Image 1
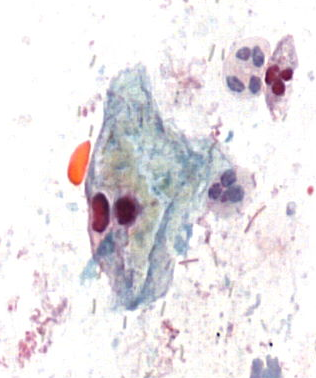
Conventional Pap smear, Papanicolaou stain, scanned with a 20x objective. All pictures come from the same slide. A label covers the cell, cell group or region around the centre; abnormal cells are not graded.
Screening result: normal cells (NILM)
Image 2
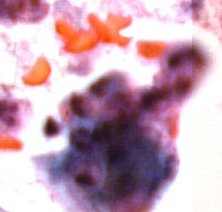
Screening result: unsuitable for assessment
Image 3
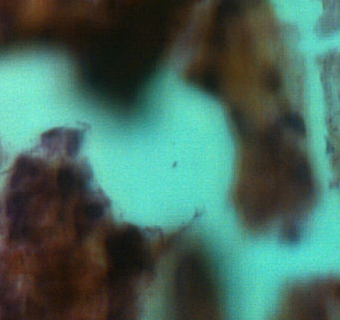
Screening result: unsuitable for assessment
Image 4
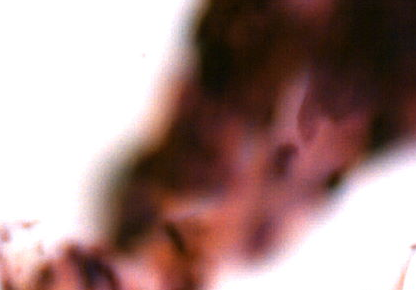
Screening result: unsuitable for assessment